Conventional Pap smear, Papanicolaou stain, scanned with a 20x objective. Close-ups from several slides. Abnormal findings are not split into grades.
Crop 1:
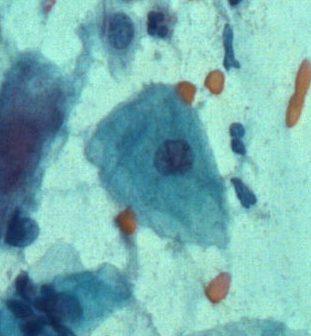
{"screening_result": "normal cells (NILM)"}
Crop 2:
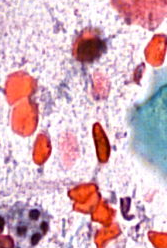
{"screening_result": "not interpretable"}
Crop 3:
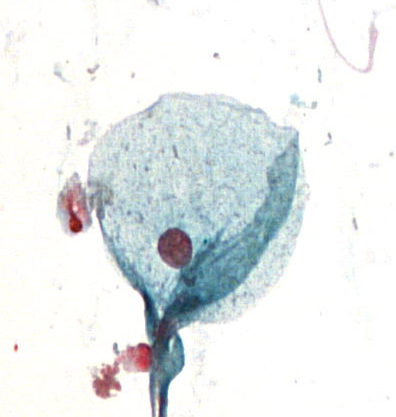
{"screening_result": "normal cells (NILM)"}
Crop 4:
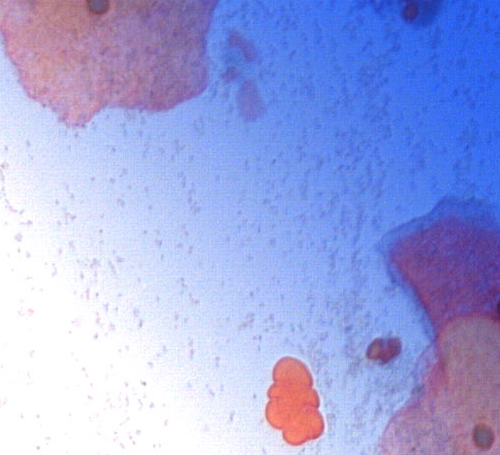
{"screening_result": "not interpretable"}
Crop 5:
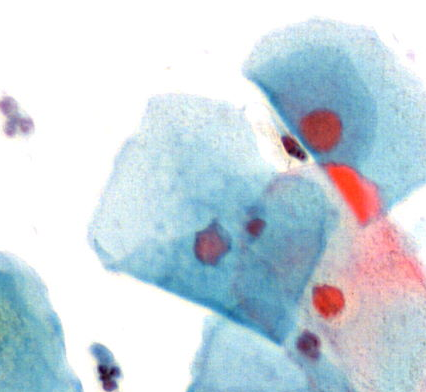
{"screening_result": "normal cells (NILM)"}